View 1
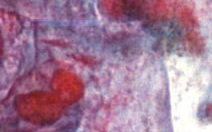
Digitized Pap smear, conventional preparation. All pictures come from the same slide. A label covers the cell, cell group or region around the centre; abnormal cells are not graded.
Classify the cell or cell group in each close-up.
Classified as not suitable for evaluation.
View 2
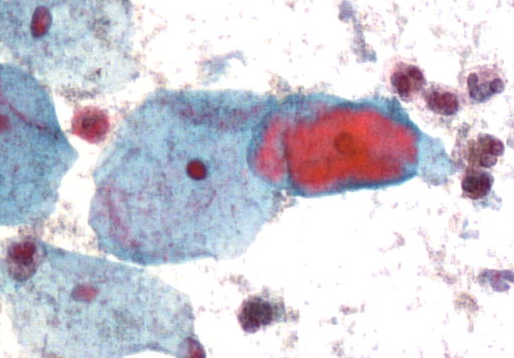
Normal cells (NILM).
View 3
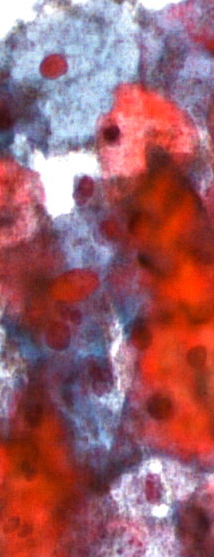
Seen here: normal cells (NILM).
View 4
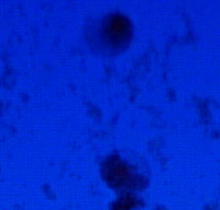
Not suitable for evaluation.
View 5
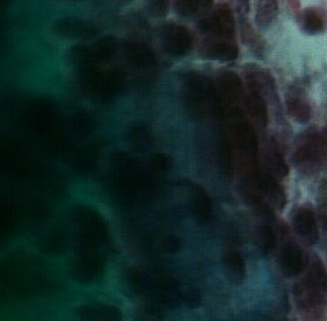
Interpretation: not suitable for evaluation.
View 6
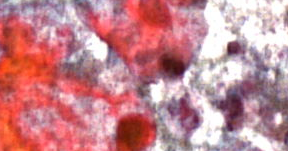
Seen here: not suitable for evaluation.